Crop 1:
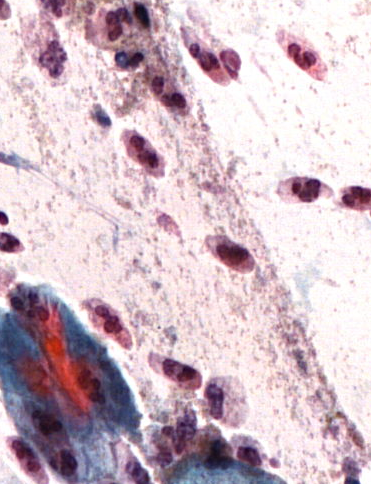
Papanicolaou-stained cervical smear.
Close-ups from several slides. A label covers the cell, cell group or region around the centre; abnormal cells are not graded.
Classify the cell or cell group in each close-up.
Interpretation: not interpretable.
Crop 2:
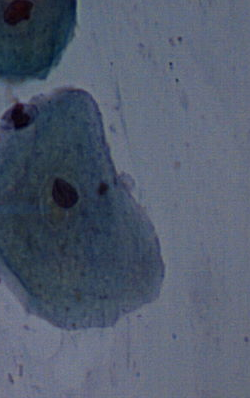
Interpretation: normal cells (NILM).